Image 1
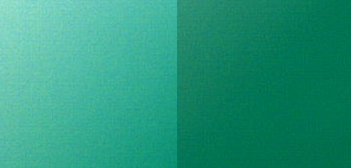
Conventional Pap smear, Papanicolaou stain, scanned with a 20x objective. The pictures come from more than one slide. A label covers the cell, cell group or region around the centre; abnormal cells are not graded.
Interpretation: not suitable for evaluation.
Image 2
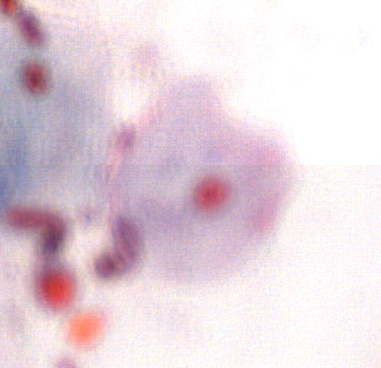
Interpretation: not suitable for evaluation.